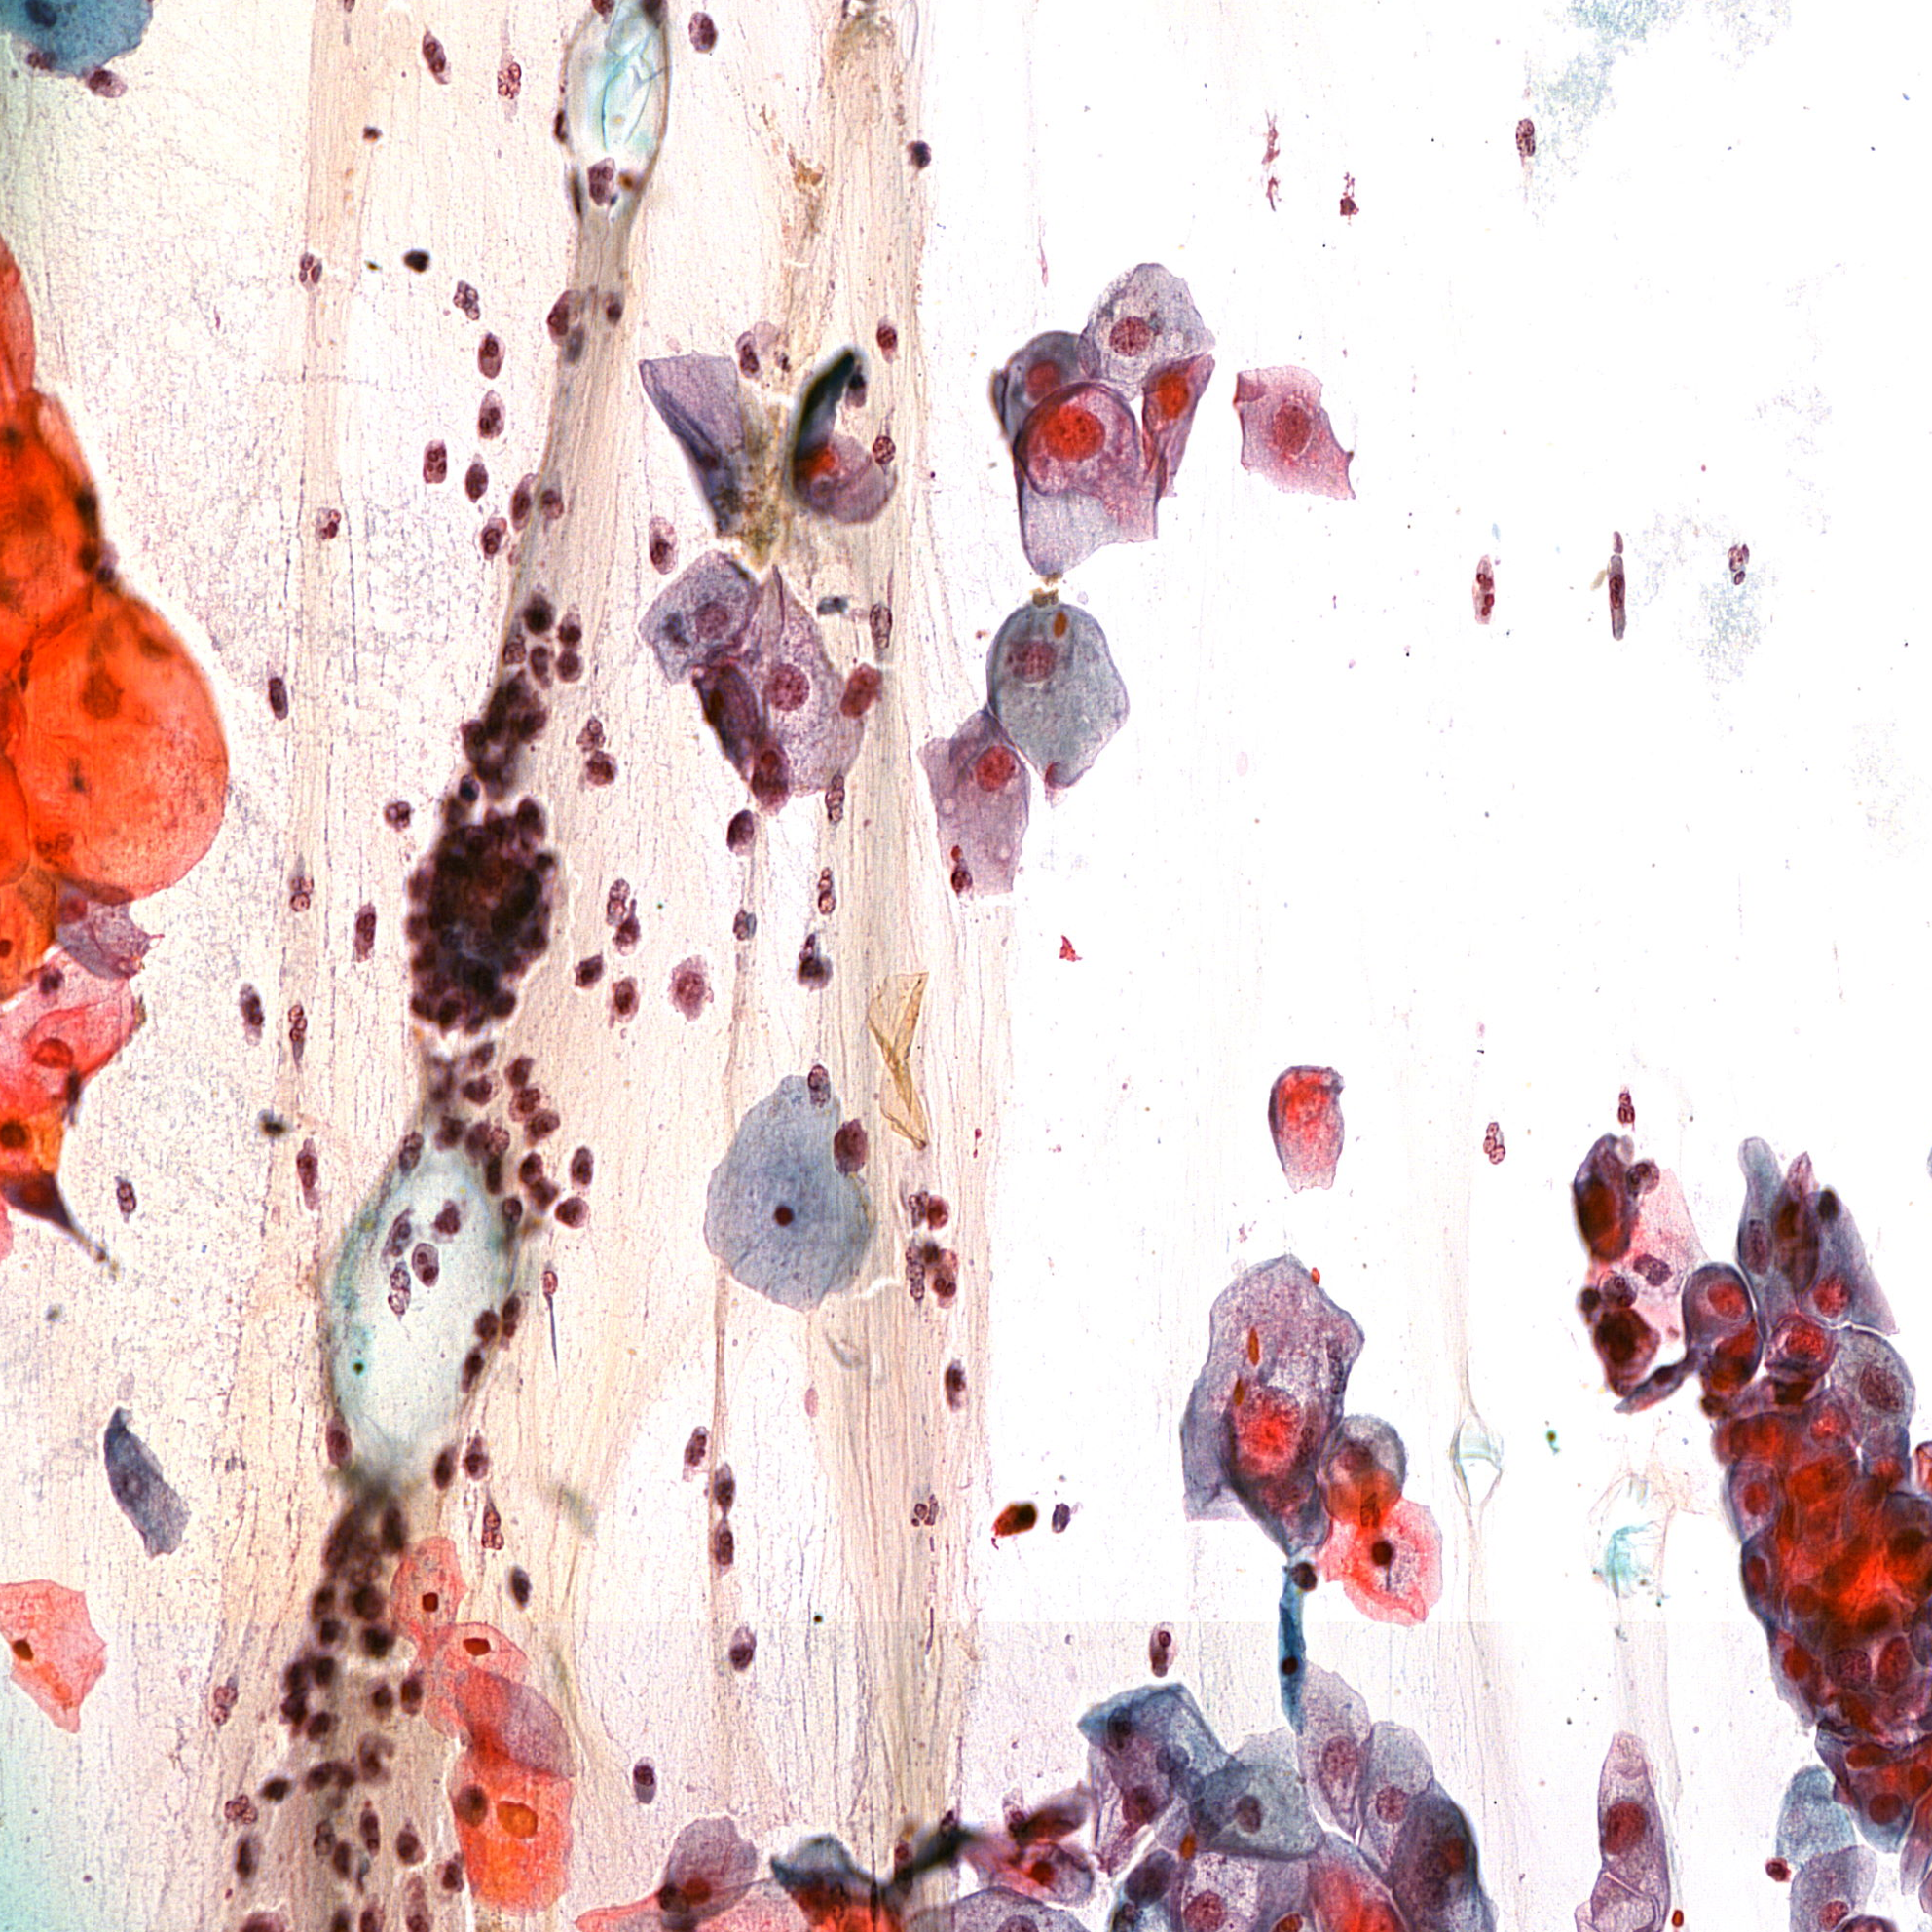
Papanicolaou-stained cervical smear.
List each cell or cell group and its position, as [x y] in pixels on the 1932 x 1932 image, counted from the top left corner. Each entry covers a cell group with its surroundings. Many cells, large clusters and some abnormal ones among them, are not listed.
Epithelial cell abnormality: [1102 416]; [1298 436]; [1314 1437]
Normal cells (NILM): [48 1649]; [1151 1734]